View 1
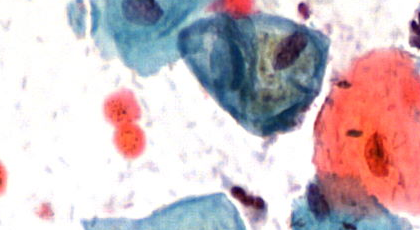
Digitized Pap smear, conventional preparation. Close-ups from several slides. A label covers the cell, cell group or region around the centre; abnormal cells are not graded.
Read as normal, NILM.
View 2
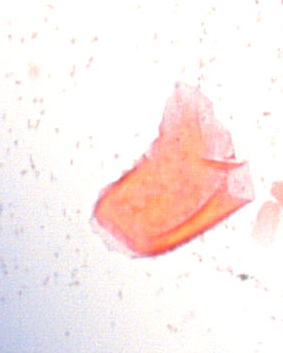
Seen here: unsuitable for assessment.